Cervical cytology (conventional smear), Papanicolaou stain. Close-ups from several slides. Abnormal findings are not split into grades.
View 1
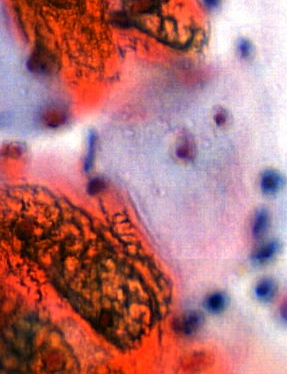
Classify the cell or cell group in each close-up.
Classified as not interpretable.
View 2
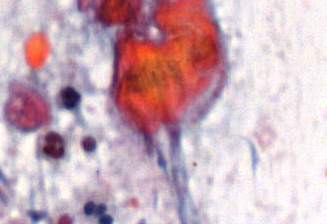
Seen here: not interpretable.